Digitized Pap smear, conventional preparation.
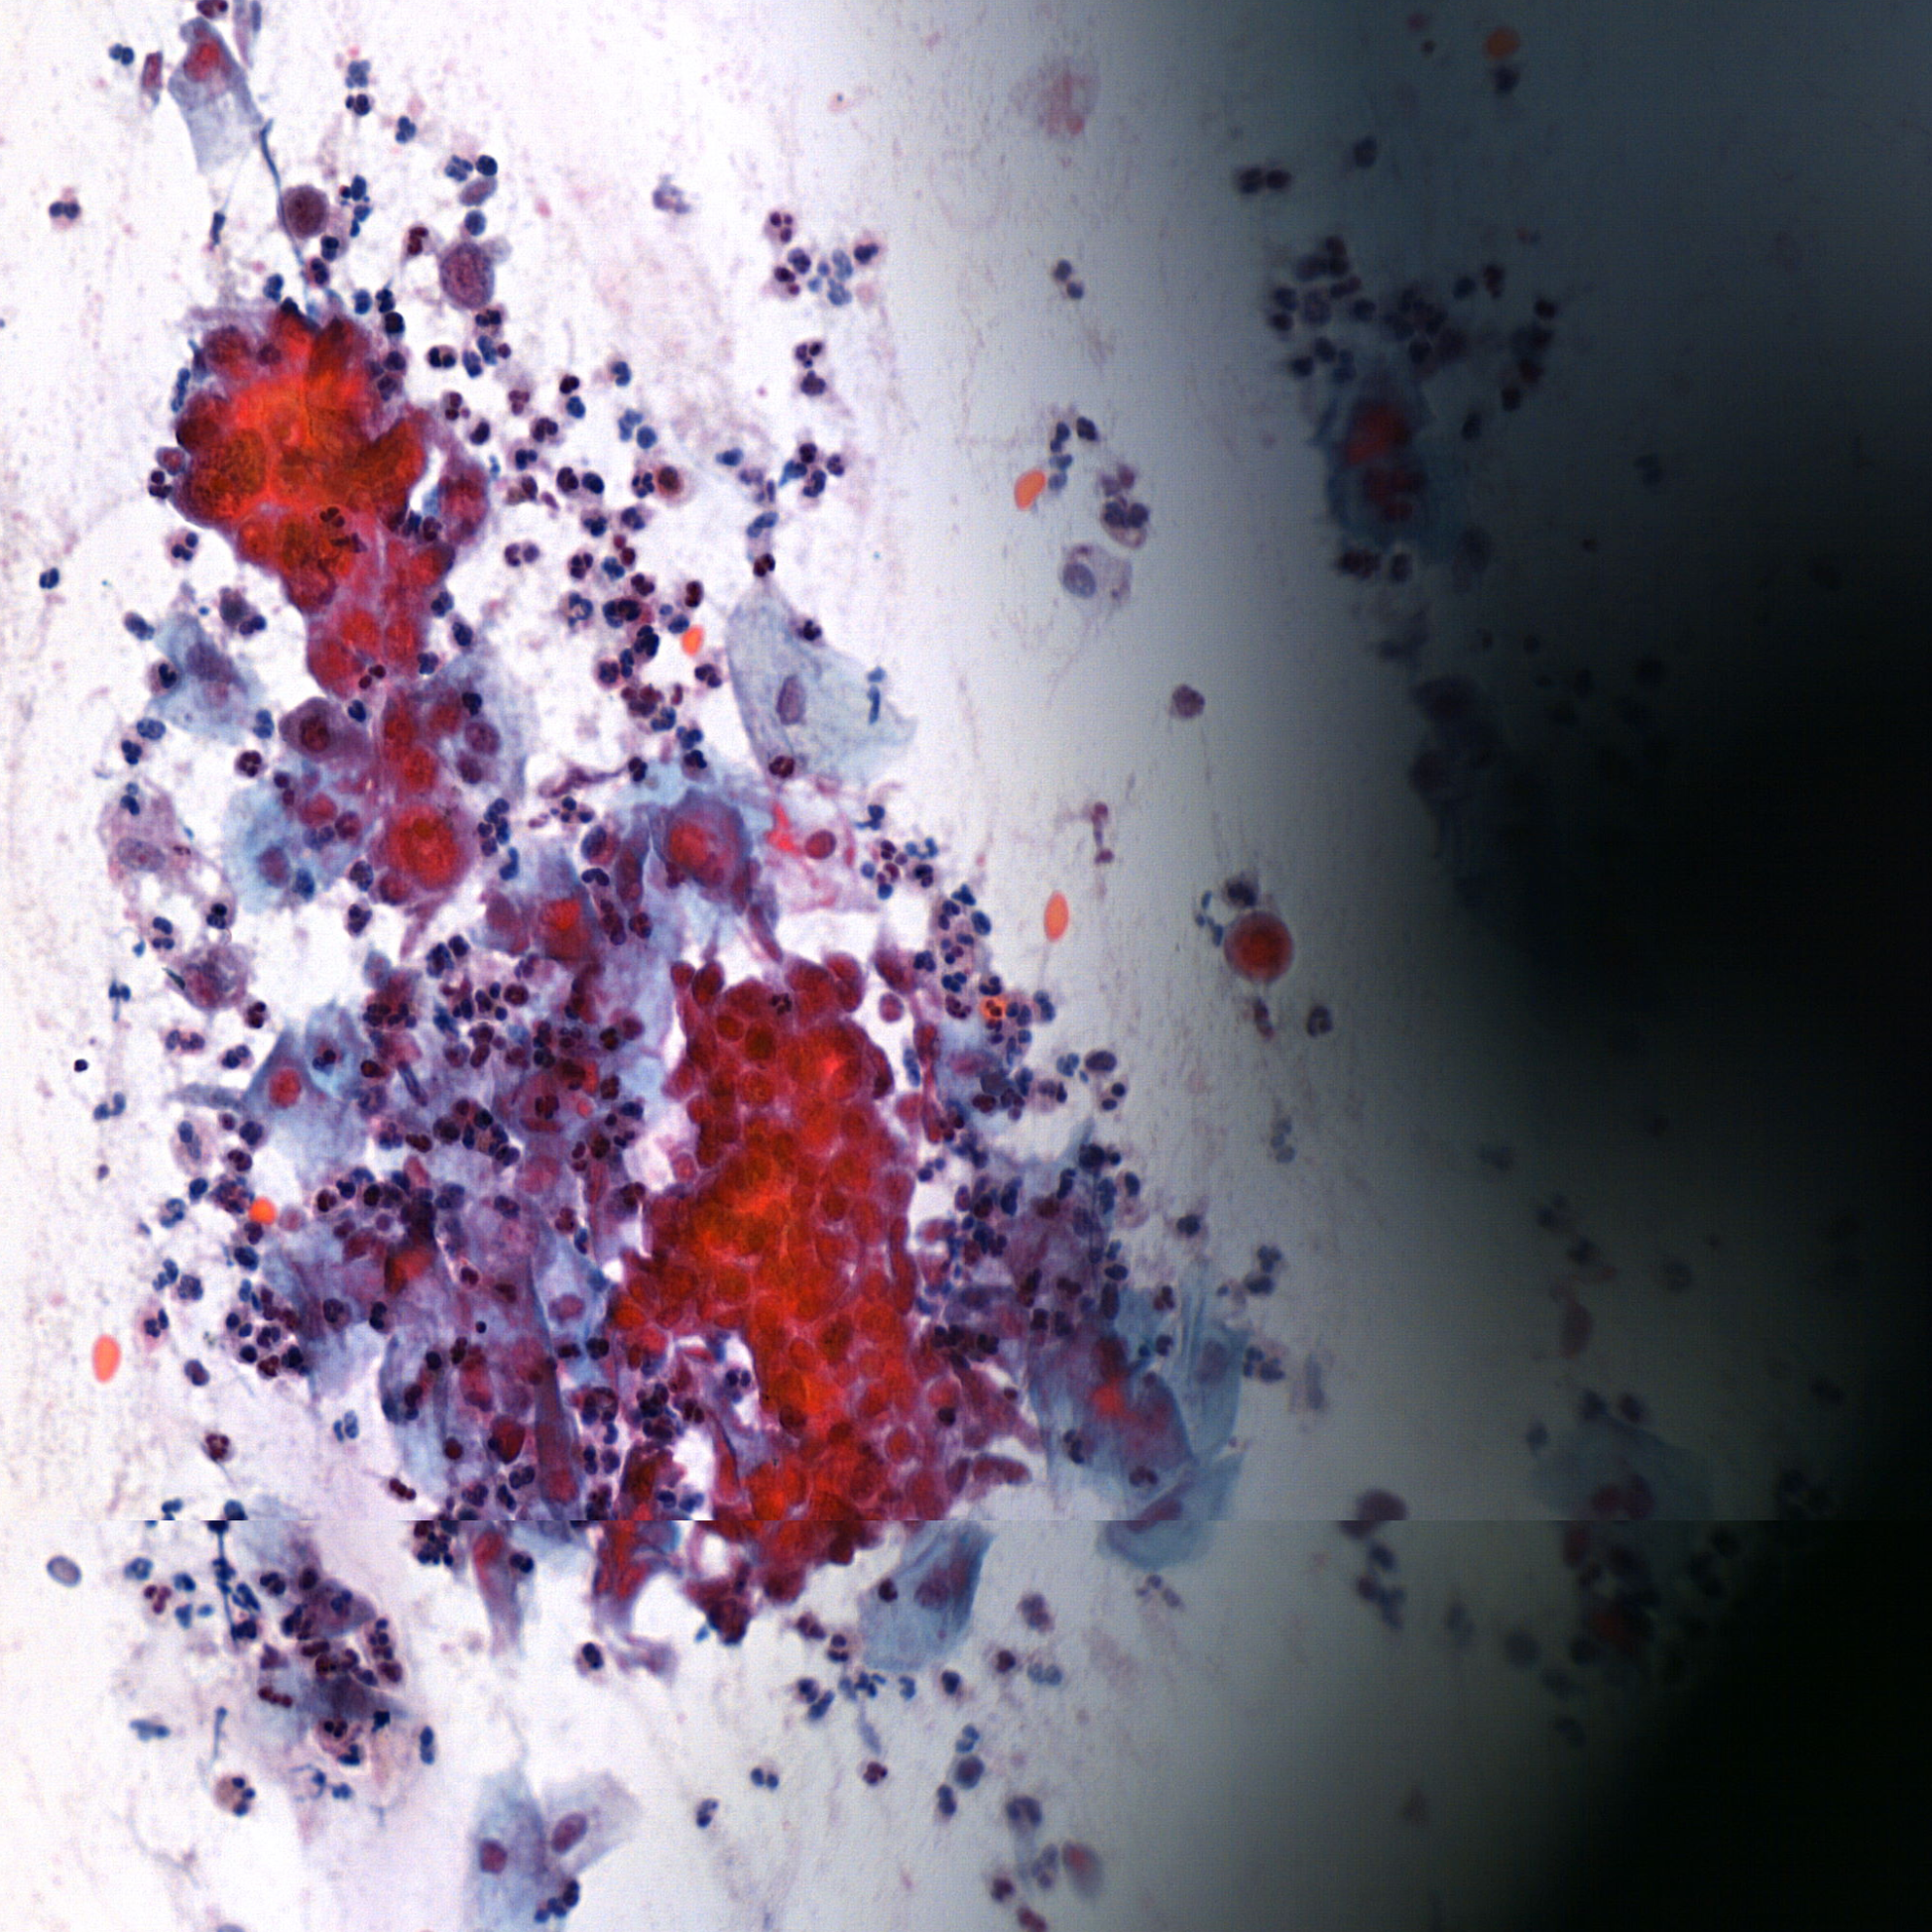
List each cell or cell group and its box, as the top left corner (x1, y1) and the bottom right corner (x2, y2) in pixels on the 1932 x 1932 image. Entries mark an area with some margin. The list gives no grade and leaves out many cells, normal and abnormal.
Epithelial cell abnormality: x1=86, y1=240, x2=523, y2=751; x1=491, y1=823, x2=755, y2=1080
Unsuitable for assessment: x1=55, y1=543, x2=358, y2=832; x1=174, y1=919, x2=477, y2=1237; x1=255, y1=1183, x2=477, y2=1404